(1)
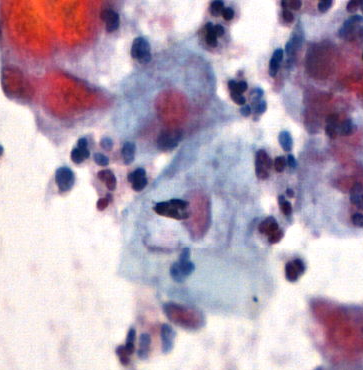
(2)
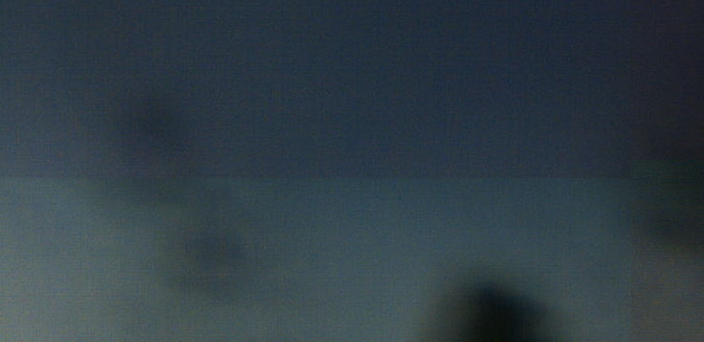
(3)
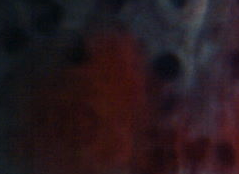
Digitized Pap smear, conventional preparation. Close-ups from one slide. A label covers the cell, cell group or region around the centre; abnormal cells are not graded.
{"image_1": "not interpretable", "image_2": "not interpretable", "image_3": "not interpretable"}